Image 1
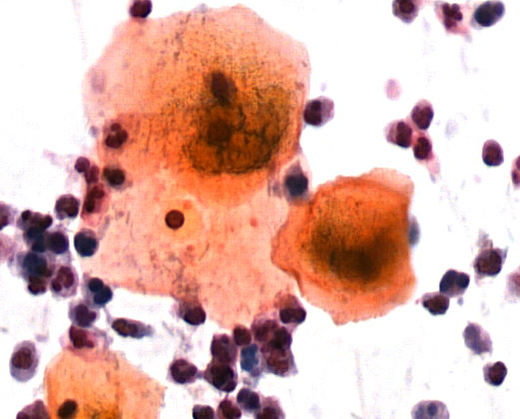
Conventional Pap smear, Papanicolaou stain, scanned with a 20x objective.
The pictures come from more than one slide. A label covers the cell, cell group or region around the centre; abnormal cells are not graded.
Seen here: negative for intraepithelial lesion or malignancy (NILM).
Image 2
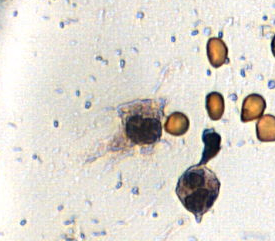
Classified as unsuitable for assessment.
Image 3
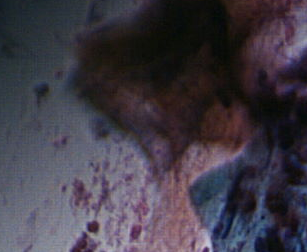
Classified as unsuitable for assessment.